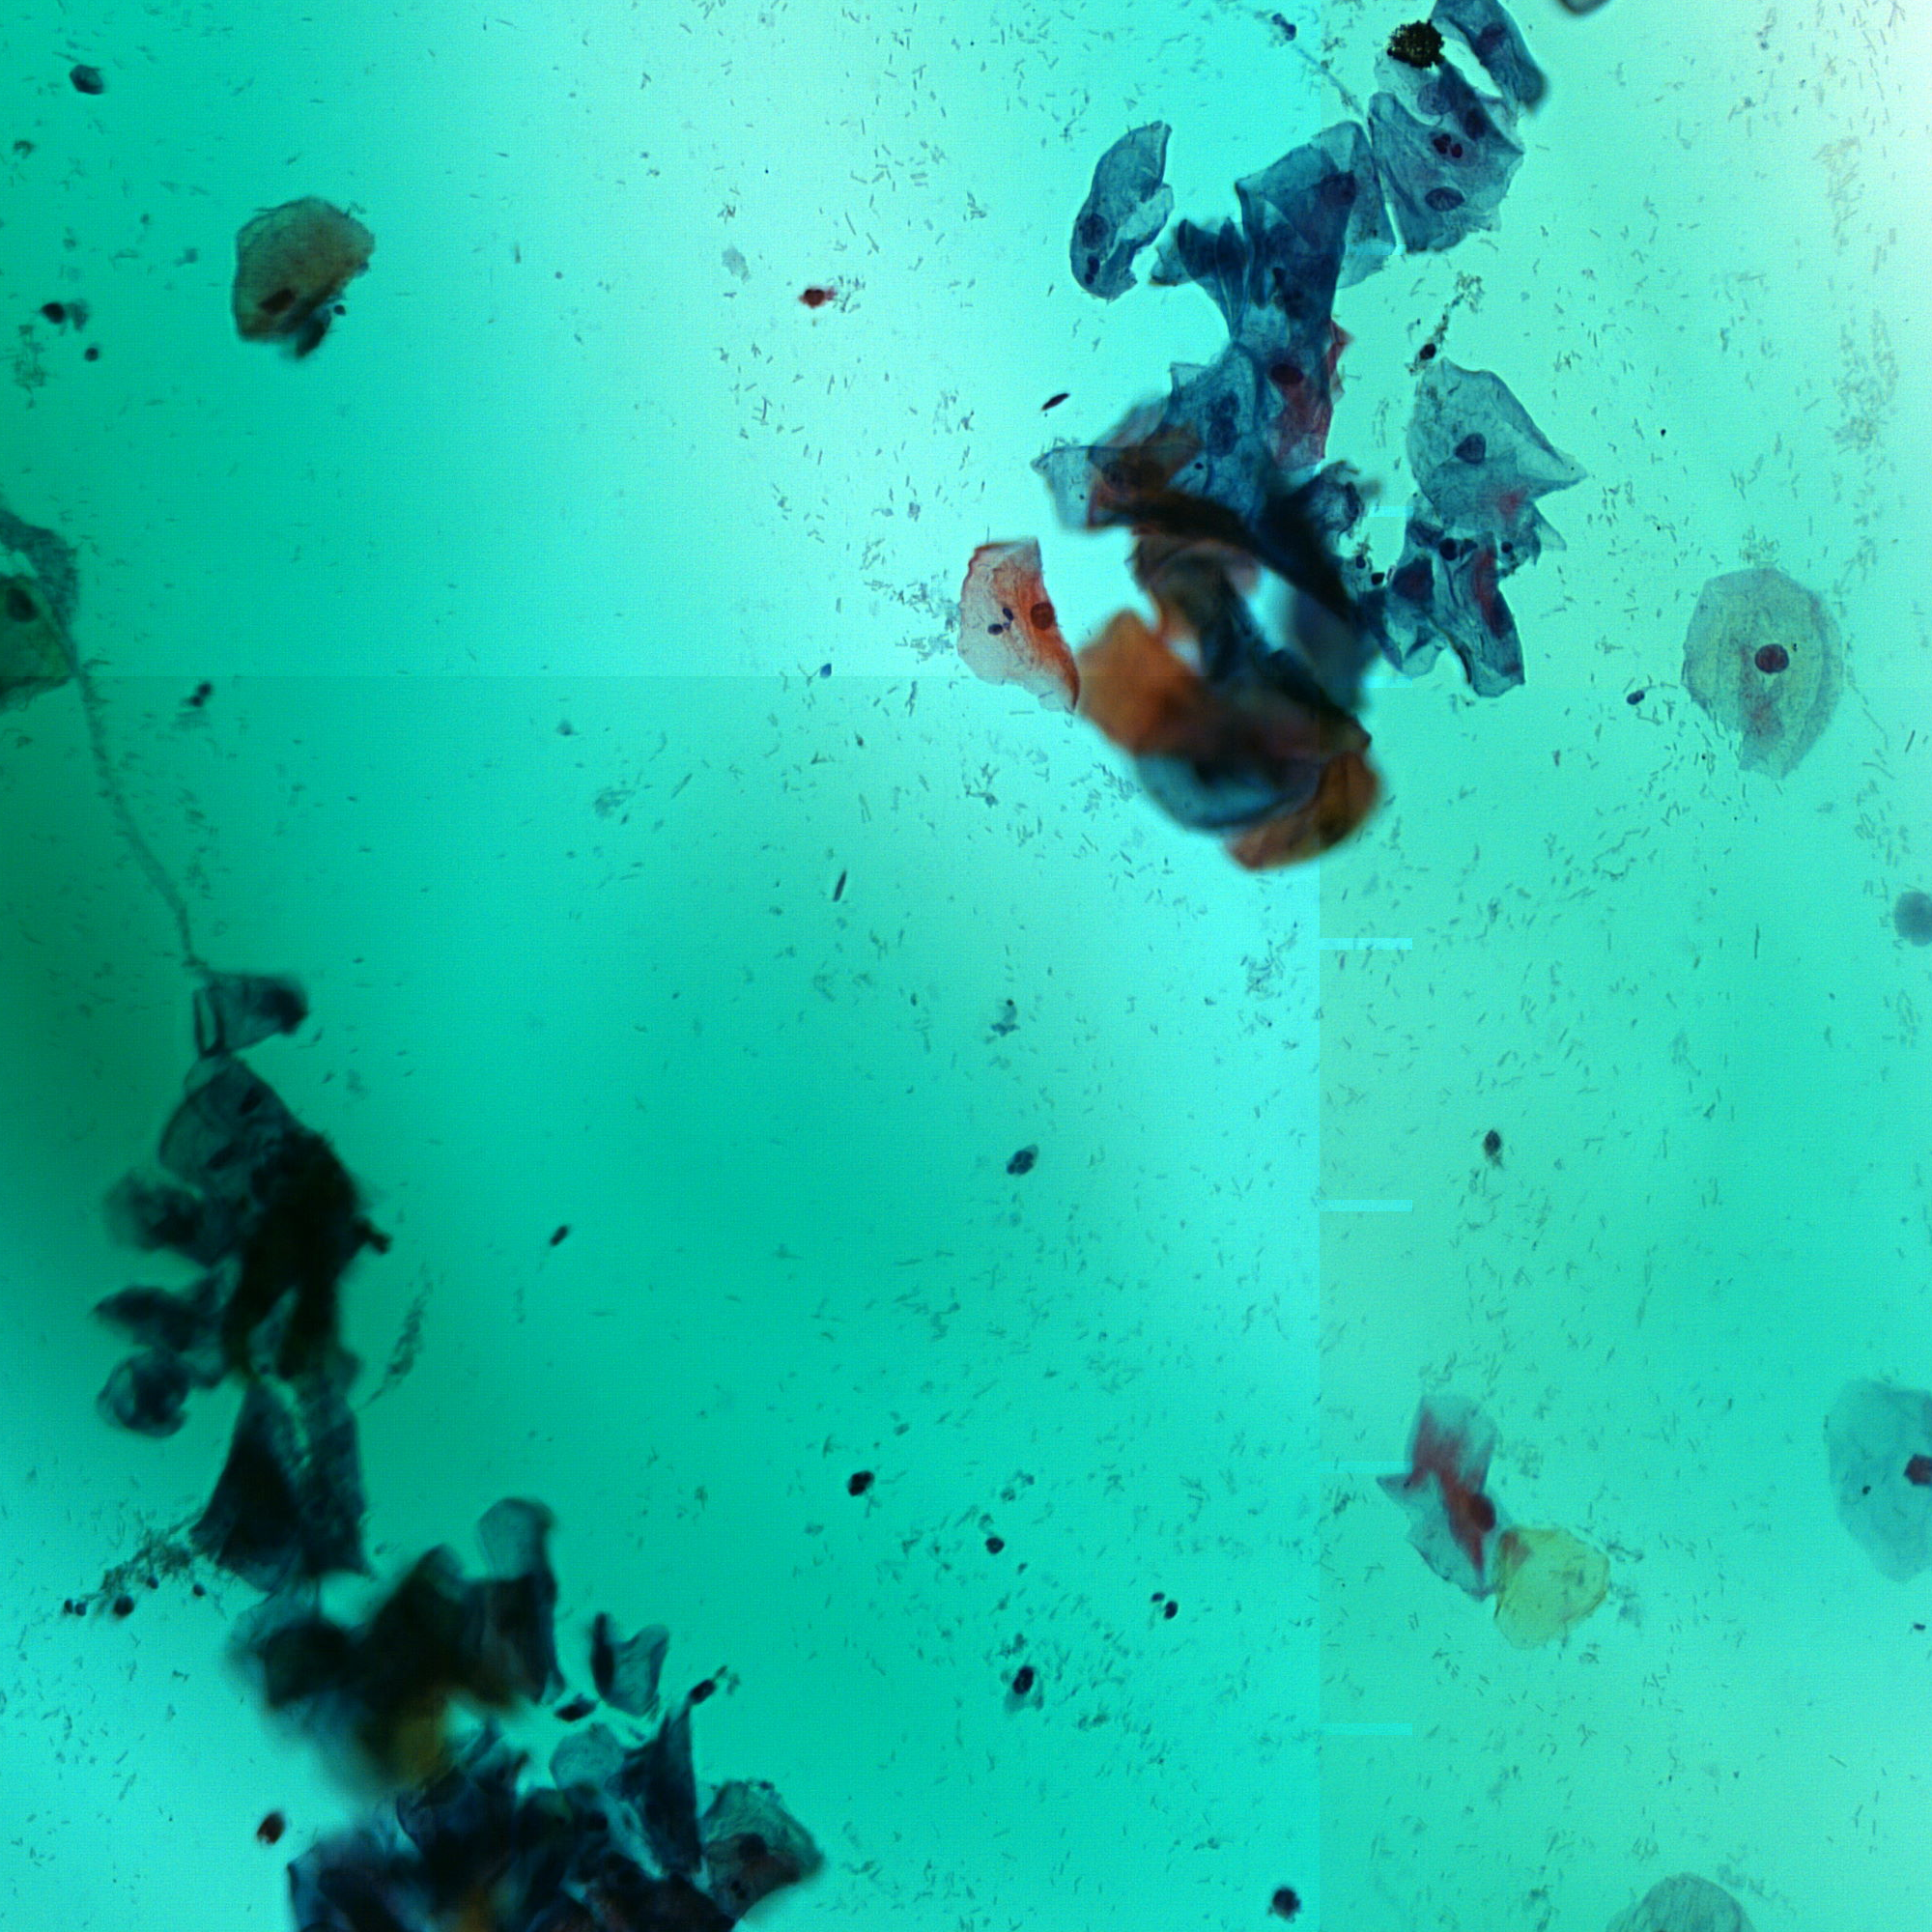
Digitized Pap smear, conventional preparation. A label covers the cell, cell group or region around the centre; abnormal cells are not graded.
Read as not interpretable.